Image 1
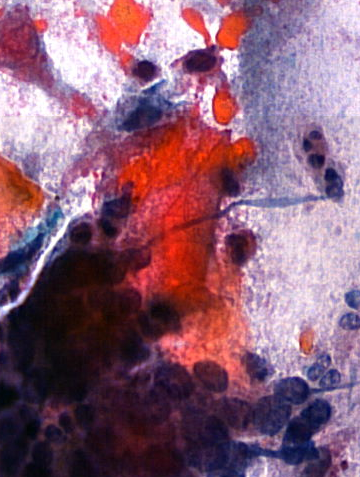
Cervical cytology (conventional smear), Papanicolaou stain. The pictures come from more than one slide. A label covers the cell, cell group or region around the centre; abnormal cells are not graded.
{"screening_result": "abnormal cells (epithelial cell abnormality)"}
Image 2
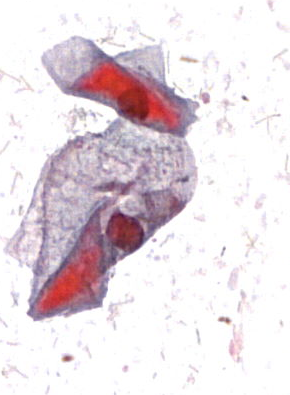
{"screening_result": "normal cells (NILM)"}
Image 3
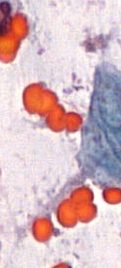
{"screening_result": "not interpretable"}
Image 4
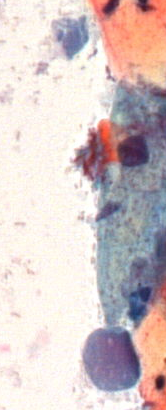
{"screening_result": "not interpretable"}
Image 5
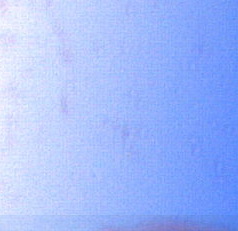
{"screening_result": "not interpretable"}
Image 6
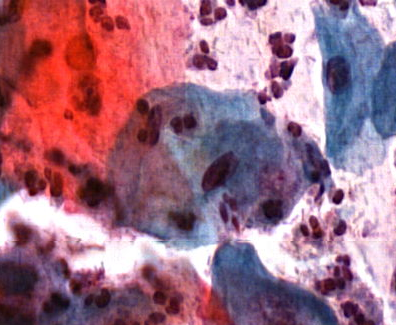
{"screening_result": "normal cells (NILM)"}